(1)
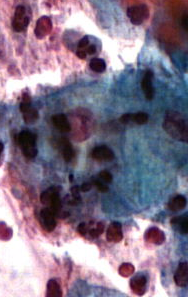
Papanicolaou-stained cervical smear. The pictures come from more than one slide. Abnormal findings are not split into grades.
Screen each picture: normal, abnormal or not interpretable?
Interpretation: normal cells (NILM).
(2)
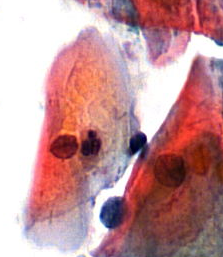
Interpretation: normal cells (NILM).
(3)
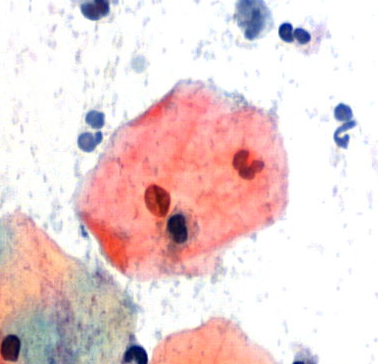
Interpretation: normal cells (NILM).
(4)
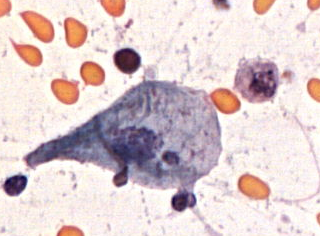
Interpretation: unsuitable for assessment.